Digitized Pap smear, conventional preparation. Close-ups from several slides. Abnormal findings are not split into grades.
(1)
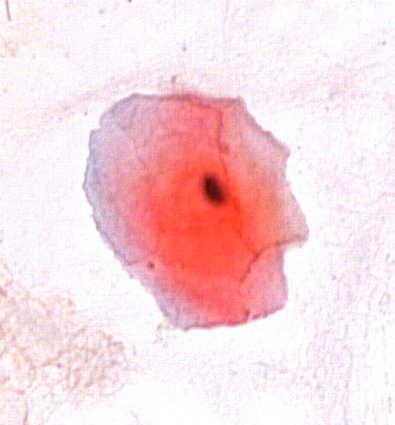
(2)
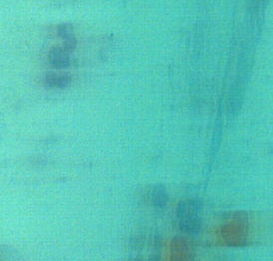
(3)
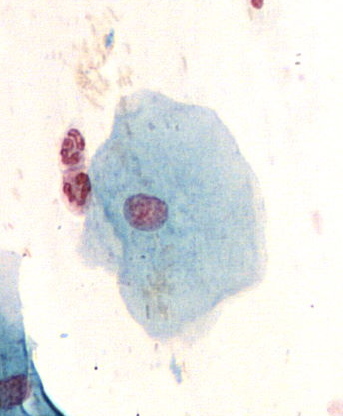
Image 1: normal, NILM
Image 2: not interpretable
Image 3: normal, NILM